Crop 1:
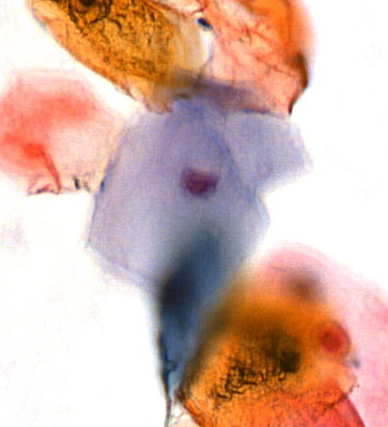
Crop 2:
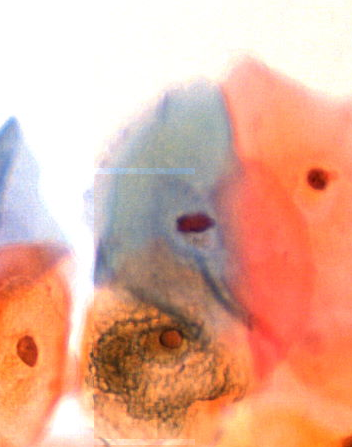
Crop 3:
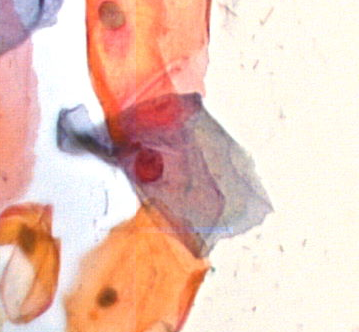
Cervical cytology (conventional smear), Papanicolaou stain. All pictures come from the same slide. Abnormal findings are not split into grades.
Crop 1: no epithelial abnormality (NILM)
Crop 2: no epithelial abnormality (NILM)
Crop 3: no epithelial abnormality (NILM)